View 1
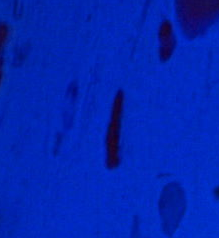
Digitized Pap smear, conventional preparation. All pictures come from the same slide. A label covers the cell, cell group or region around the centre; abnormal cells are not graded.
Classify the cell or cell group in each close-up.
Unsuitable for assessment.
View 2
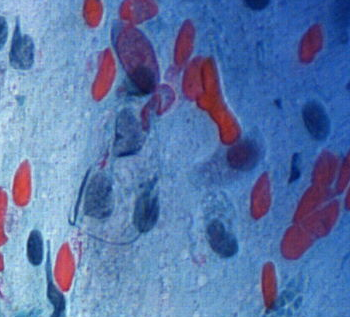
Interpretation: normal cells (NILM).
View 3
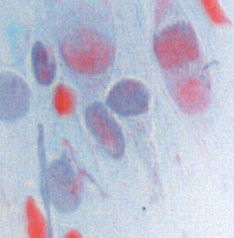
Seen here: normal cells (NILM).